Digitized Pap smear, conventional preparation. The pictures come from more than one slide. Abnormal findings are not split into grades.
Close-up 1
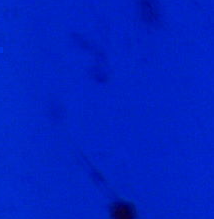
{"screening_result": "not interpretable"}
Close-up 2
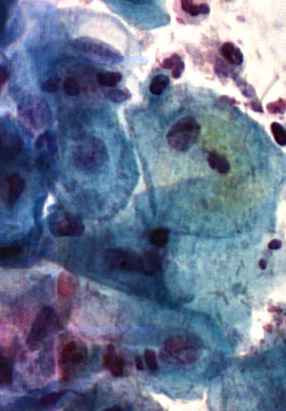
{"screening_result": "normal cells (NILM)"}